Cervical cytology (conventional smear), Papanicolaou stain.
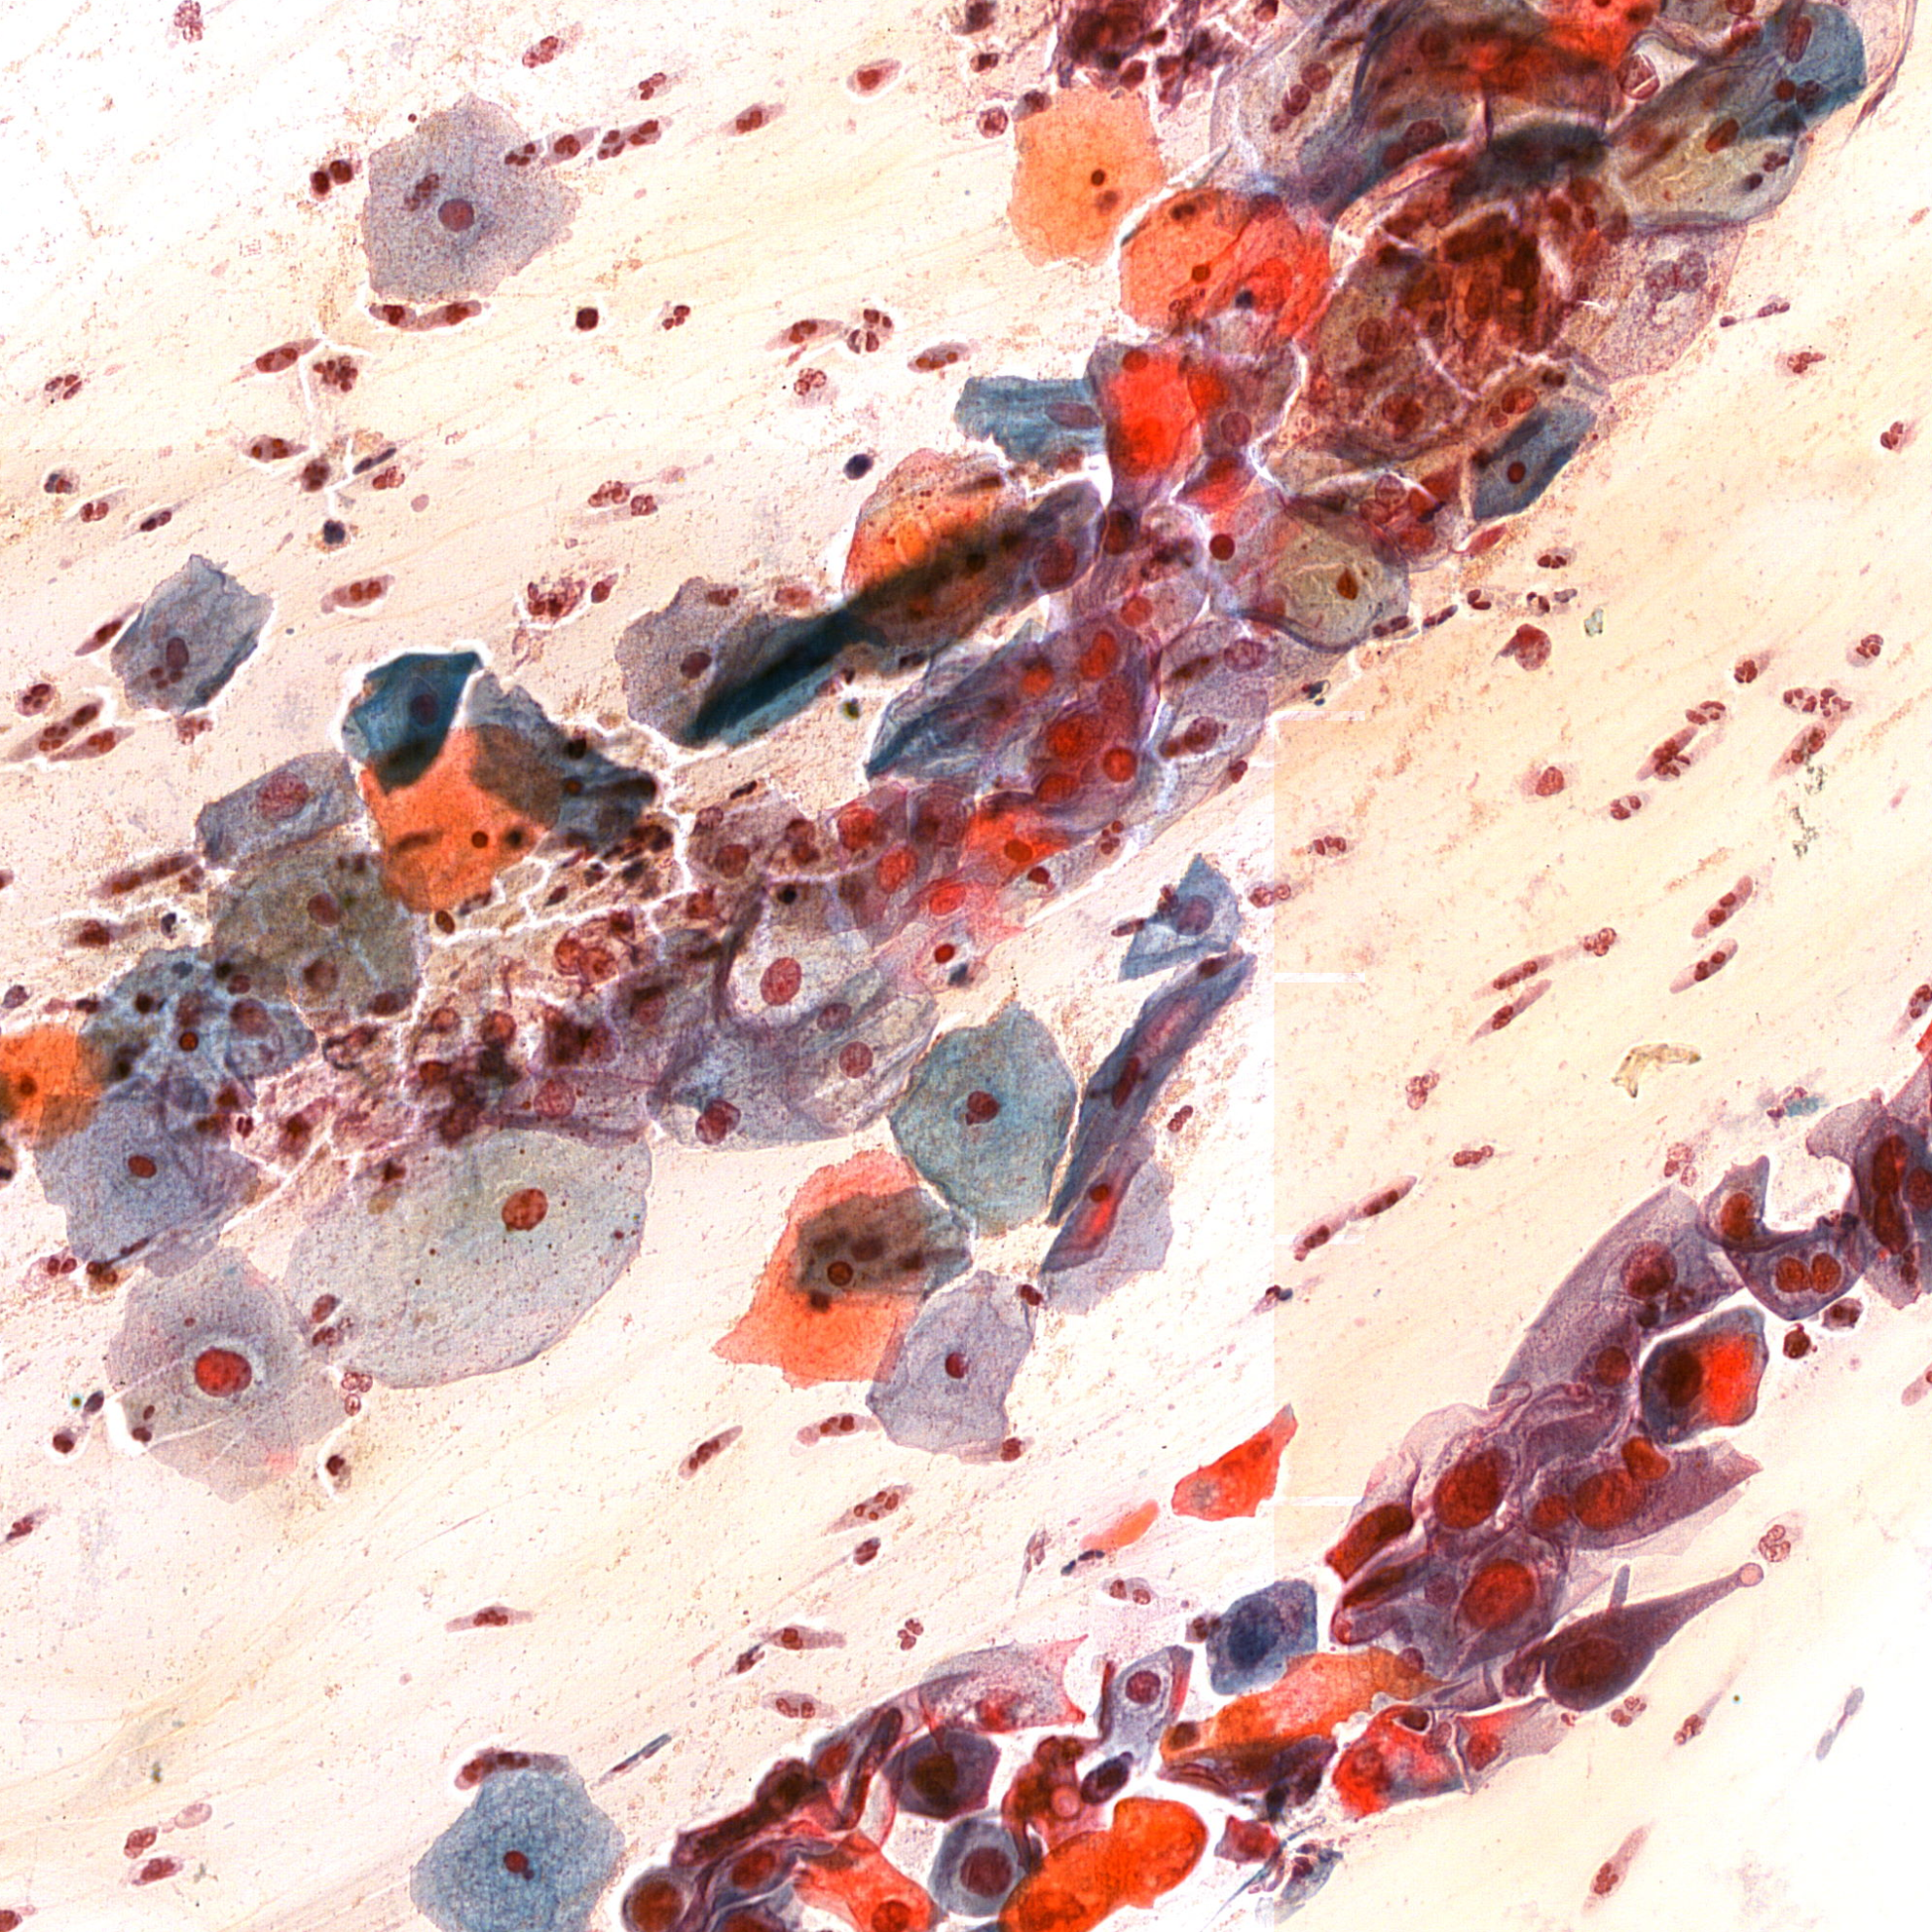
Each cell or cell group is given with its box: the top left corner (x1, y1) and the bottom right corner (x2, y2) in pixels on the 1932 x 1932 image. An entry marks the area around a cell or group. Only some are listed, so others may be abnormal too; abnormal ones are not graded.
- x1=929, y1=25, x2=1213, y2=320: normal cells (NILM)
- x1=272, y1=13, x2=653, y2=408: normal cells (NILM)
- x1=987, y1=280, x2=1311, y2=581: epithelial cell abnormality
- x1=482, y1=593, x2=720, y2=817: normal cells (NILM)
- x1=1756, y1=1076, x2=1932, y2=1387: epithelial cell abnormality
- x1=664, y1=1138, x2=1120, y2=1528: normal cells (NILM)
- x1=1554, y1=1231, x2=1862, y2=1508: epithelial cell abnormality
- x1=1060, y1=1562, x2=1550, y2=1915: epithelial cell abnormality
- x1=859, y1=1685, x2=1305, y2=1931: epithelial cell abnormality